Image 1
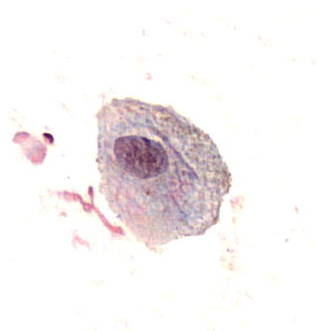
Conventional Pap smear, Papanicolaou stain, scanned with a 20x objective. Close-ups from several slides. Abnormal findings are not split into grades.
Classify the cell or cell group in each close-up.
Interpretation: abnormal cells (epithelial cell abnormality).
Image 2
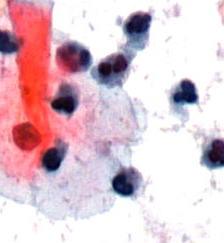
Read as no epithelial abnormality (NILM).
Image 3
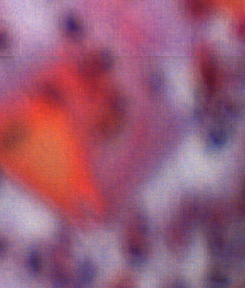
Read as not suitable for evaluation.
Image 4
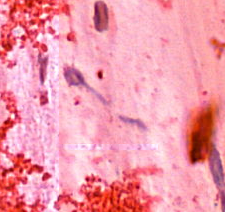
Classified as not suitable for evaluation.
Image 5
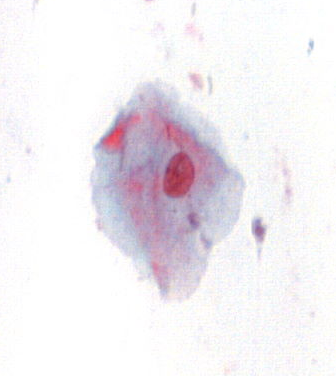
No epithelial abnormality (NILM).
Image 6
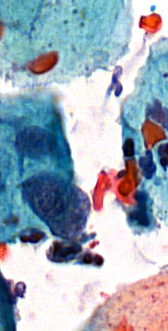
Classified as abnormal cells (epithelial cell abnormality).
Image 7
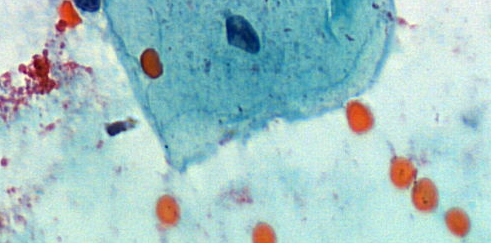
Read as no epithelial abnormality (NILM).
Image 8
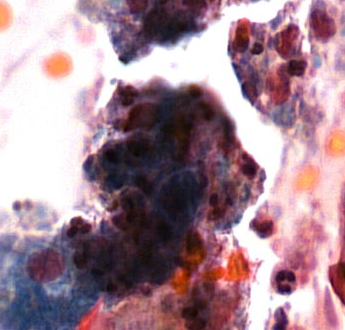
Interpretation: not suitable for evaluation.